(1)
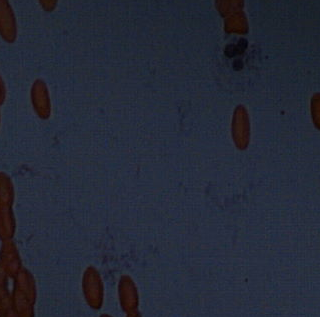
Papanicolaou-stained cervical smear.
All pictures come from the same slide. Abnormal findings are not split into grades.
Classified as not suitable for evaluation.
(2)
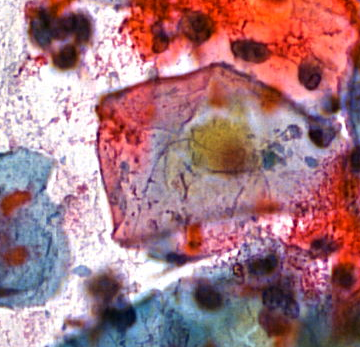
Seen here: no epithelial abnormality (NILM).
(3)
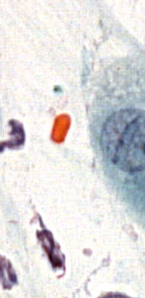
Not suitable for evaluation.
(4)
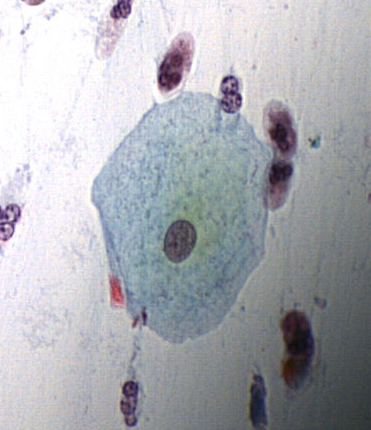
Read as no epithelial abnormality (NILM).
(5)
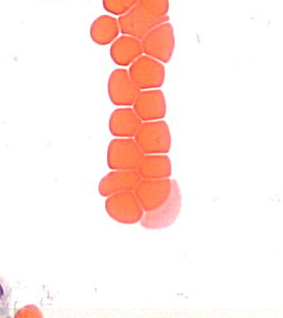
Interpretation: not suitable for evaluation.
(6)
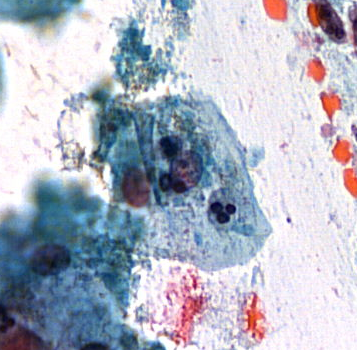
Interpretation: no epithelial abnormality (NILM).